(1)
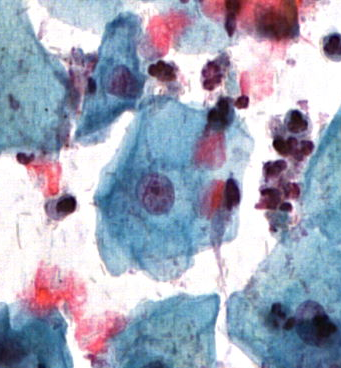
Digitized Pap smear, conventional preparation.
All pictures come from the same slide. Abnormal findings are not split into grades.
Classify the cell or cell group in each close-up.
Read as normal cells (NILM).
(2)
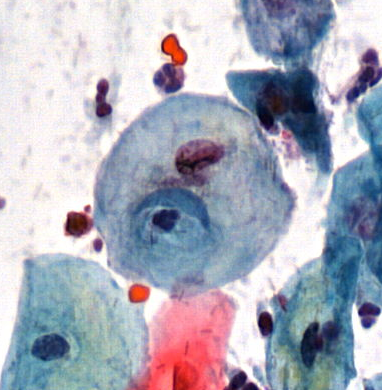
Seen here: normal cells (NILM).
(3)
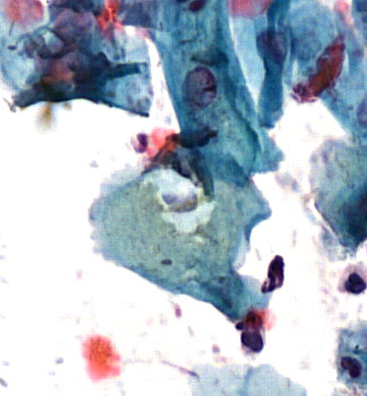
Normal cells (NILM).
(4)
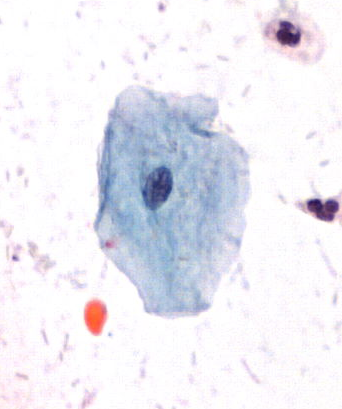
Classified as normal cells (NILM).
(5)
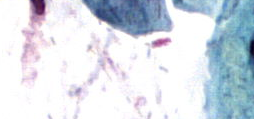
Seen here: not suitable for evaluation.
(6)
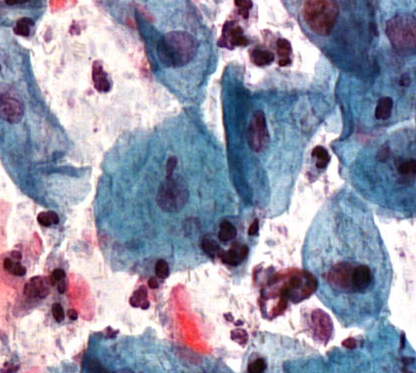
Normal cells (NILM).
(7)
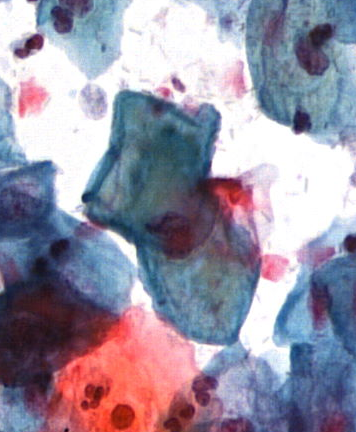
Seen here: normal cells (NILM).
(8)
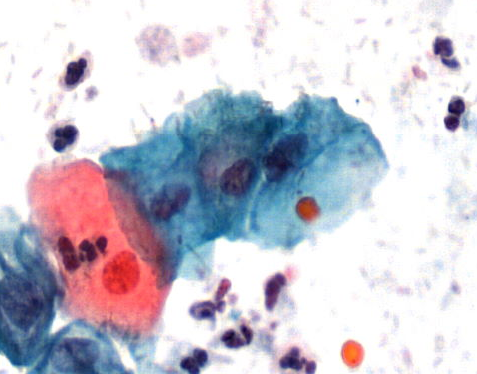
Interpretation: abnormal cells (epithelial cell abnormality).